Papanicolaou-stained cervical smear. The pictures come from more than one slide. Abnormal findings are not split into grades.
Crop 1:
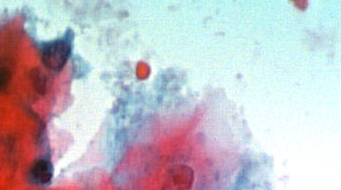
Seen here: not suitable for evaluation.
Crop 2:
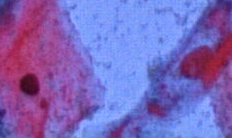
Classified as not suitable for evaluation.
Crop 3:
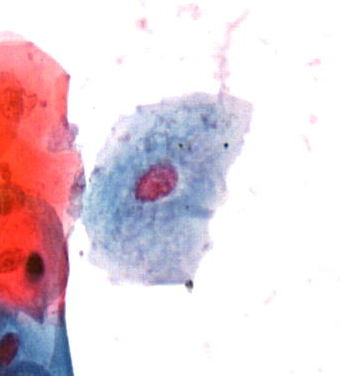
Normal cells (NILM).
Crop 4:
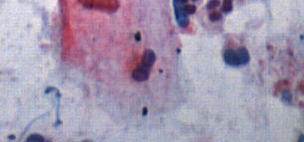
Classified as not suitable for evaluation.
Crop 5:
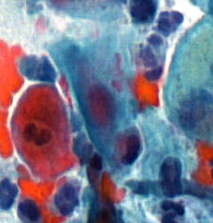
Read as normal cells (NILM).
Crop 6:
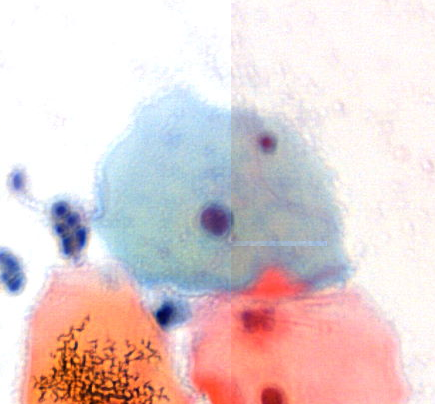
Read as not suitable for evaluation.
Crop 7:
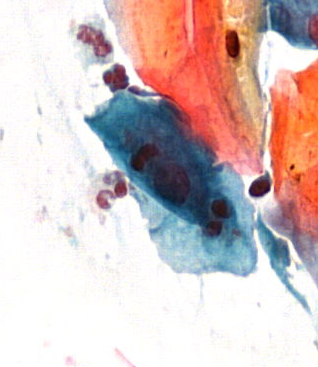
Seen here: normal cells (NILM).
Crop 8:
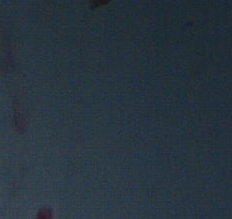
Seen here: not suitable for evaluation.